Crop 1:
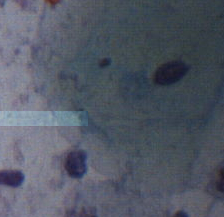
Digitized Pap smear, conventional preparation.
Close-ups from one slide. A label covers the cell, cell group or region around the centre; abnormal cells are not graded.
Classified as normal, NILM.
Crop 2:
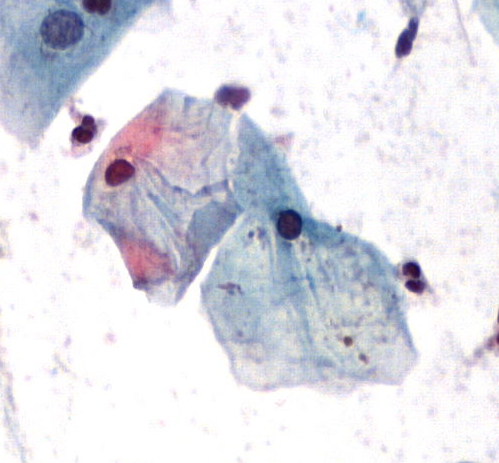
Read as normal, NILM.
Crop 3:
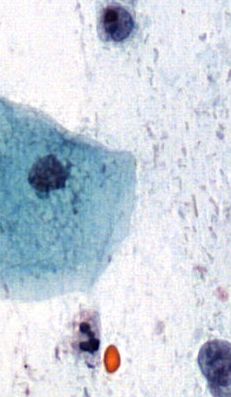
Classified as normal, NILM.
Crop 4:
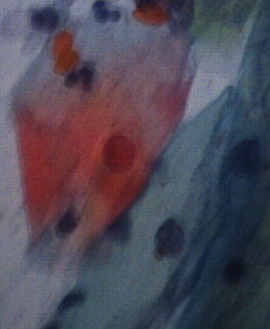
Normal, NILM.